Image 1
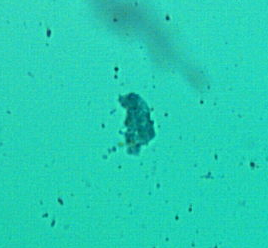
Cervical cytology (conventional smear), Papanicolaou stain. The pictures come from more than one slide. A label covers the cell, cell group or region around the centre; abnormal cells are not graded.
Seen here: not suitable for evaluation.
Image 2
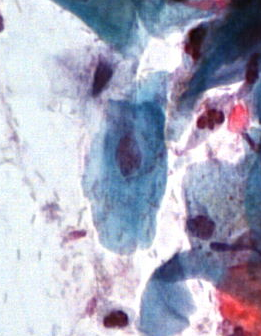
Classified as negative for intraepithelial lesion or malignancy (NILM).
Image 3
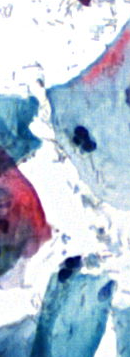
Seen here: not suitable for evaluation.
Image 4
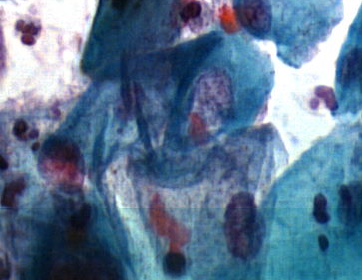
Read as epithelial cell abnormality.
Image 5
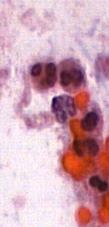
Read as not suitable for evaluation.